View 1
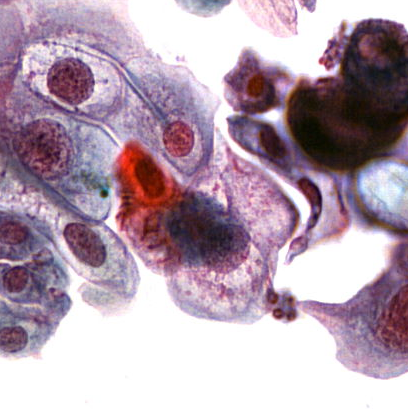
Cervical cytology (conventional smear), Papanicolaou stain.
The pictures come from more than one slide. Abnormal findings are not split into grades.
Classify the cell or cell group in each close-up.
Epithelial cell abnormality.
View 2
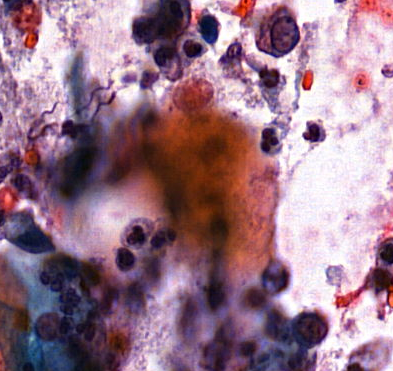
Read as unsuitable for assessment.
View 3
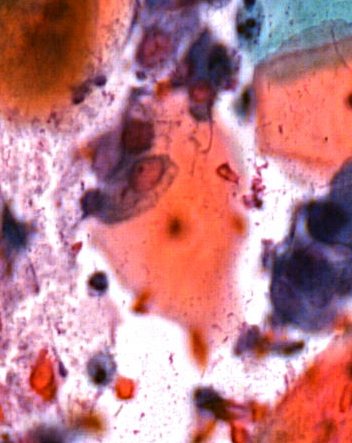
Unsuitable for assessment.
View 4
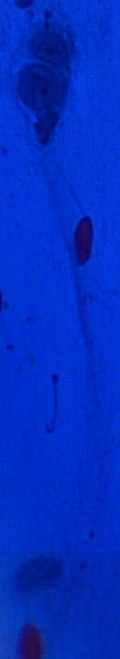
Seen here: unsuitable for assessment.
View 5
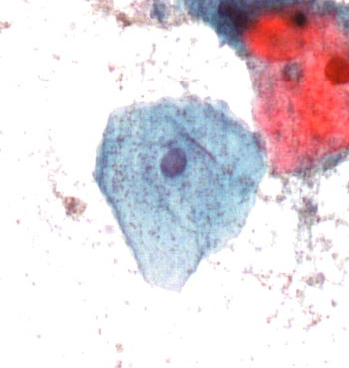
Classified as negative for intraepithelial lesion or malignancy (NILM).